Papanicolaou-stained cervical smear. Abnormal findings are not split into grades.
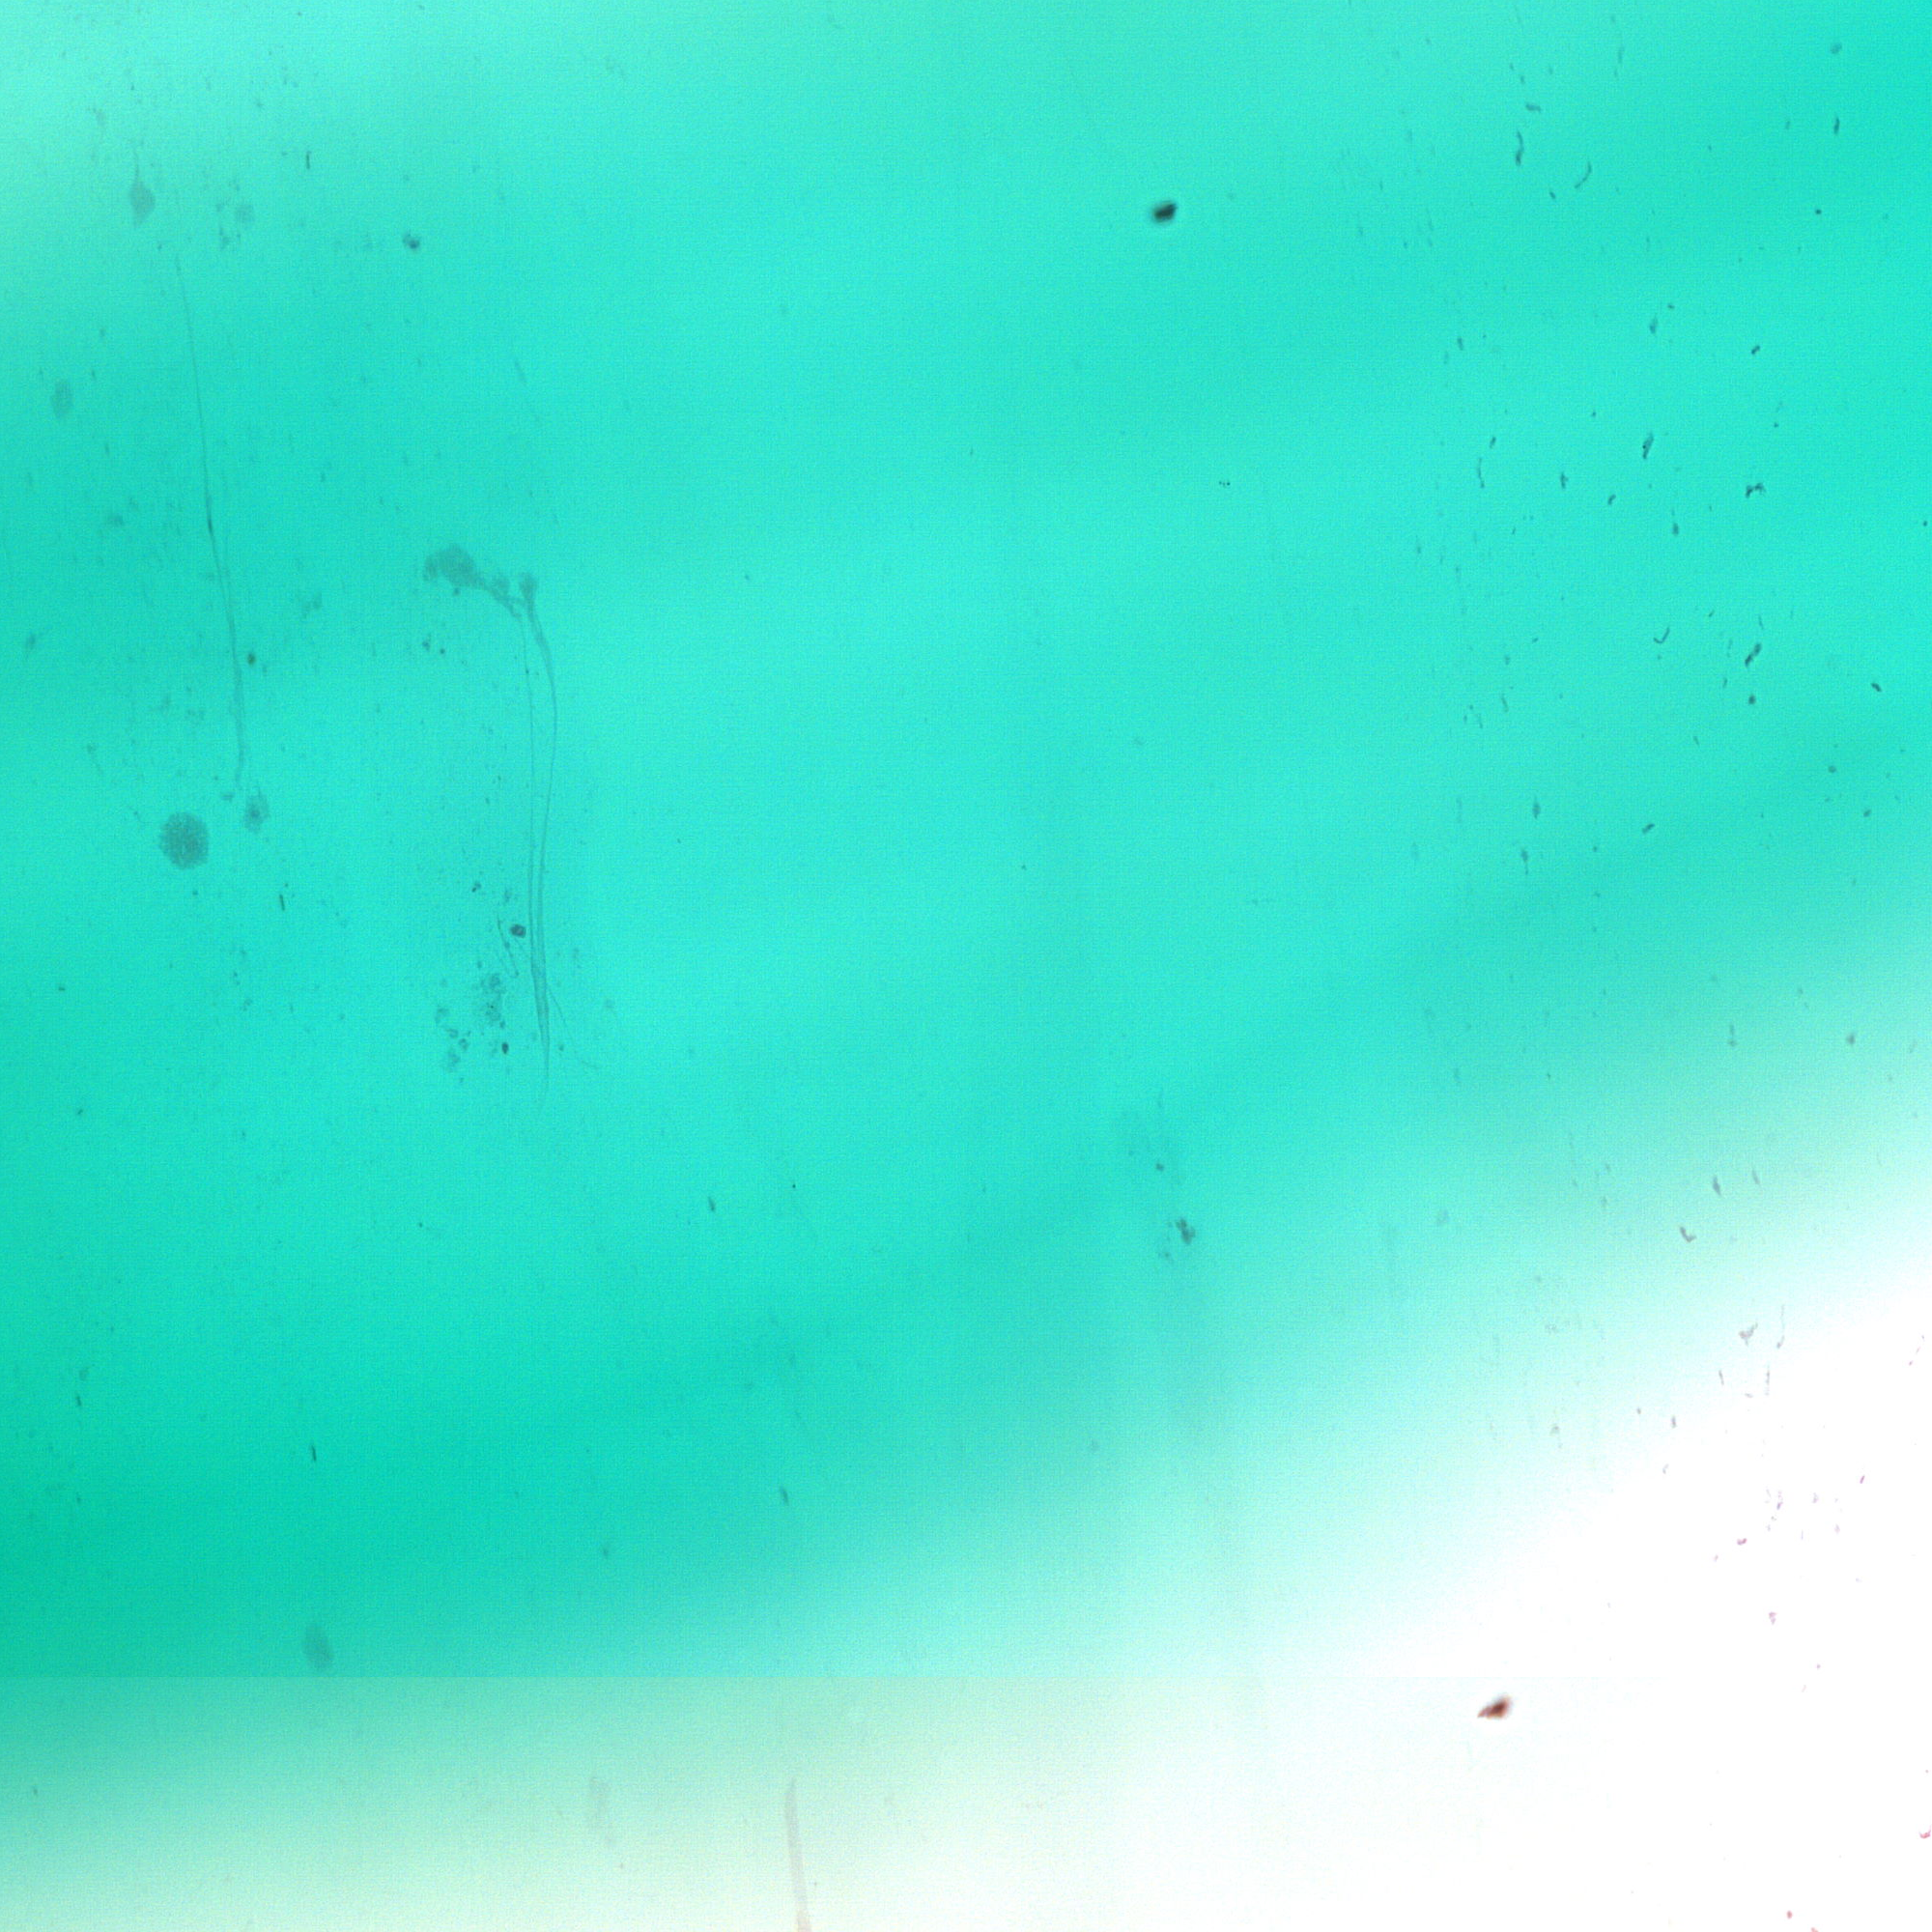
Screening result: not interpretable